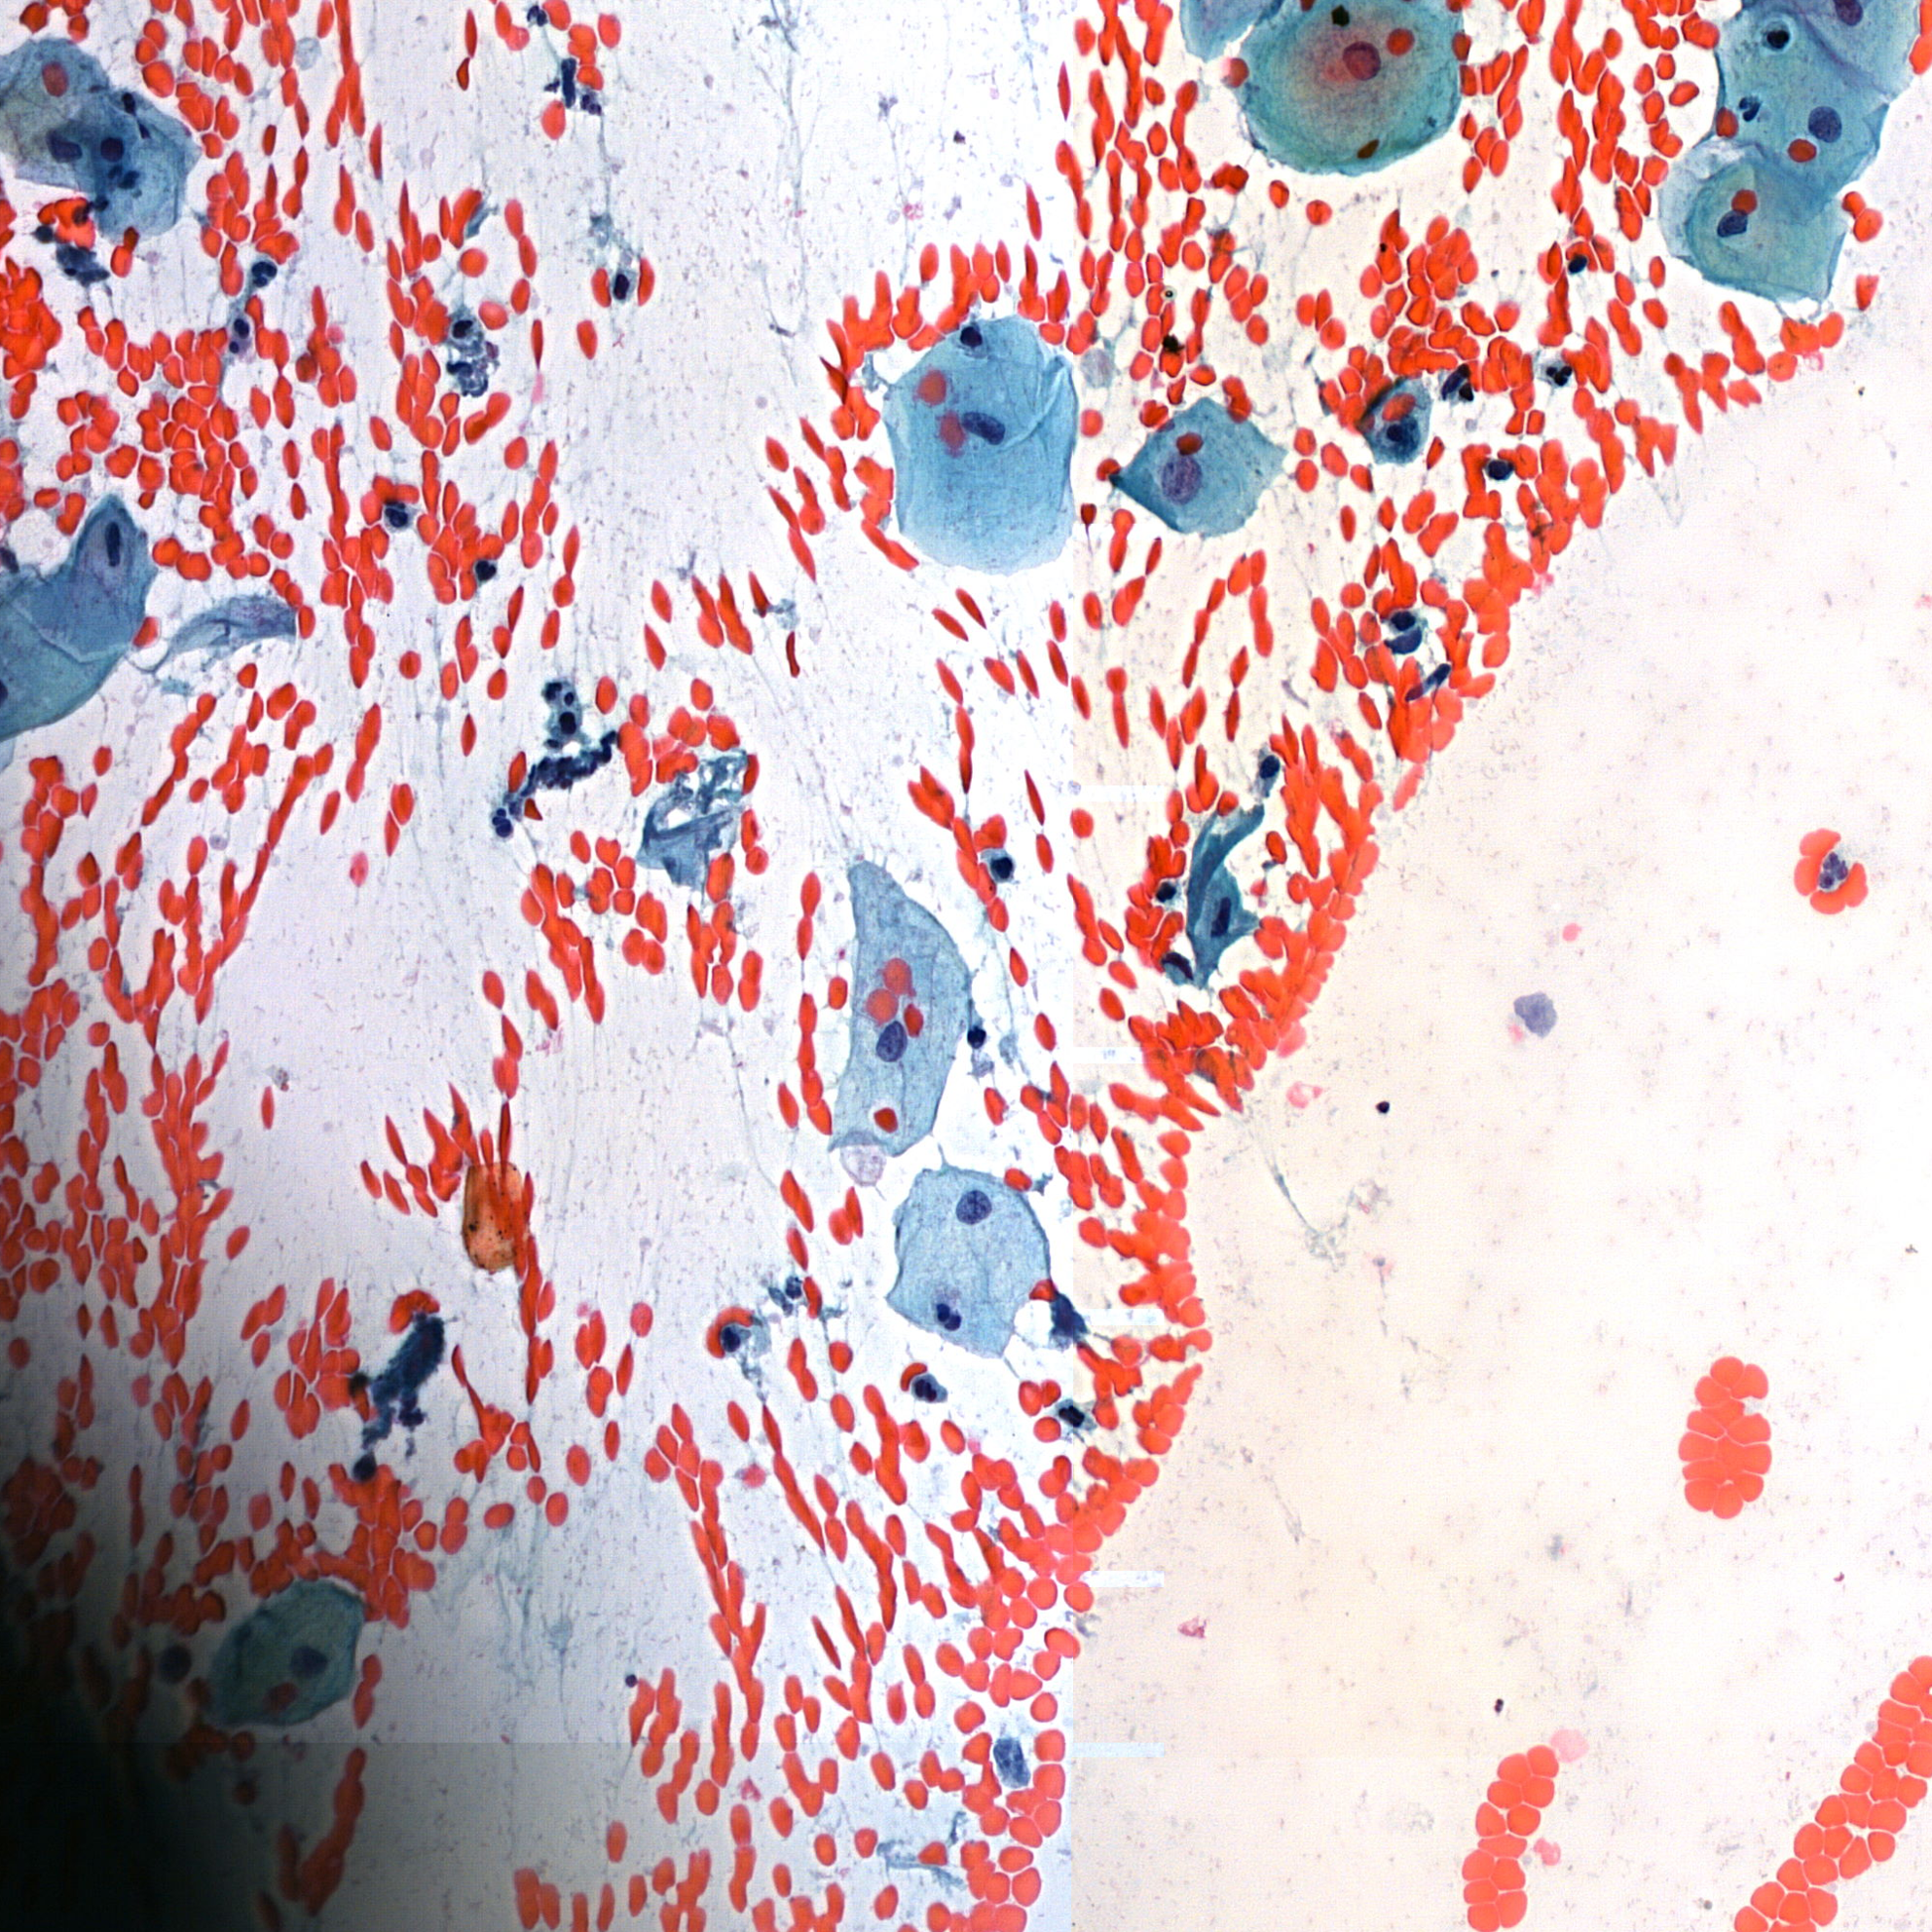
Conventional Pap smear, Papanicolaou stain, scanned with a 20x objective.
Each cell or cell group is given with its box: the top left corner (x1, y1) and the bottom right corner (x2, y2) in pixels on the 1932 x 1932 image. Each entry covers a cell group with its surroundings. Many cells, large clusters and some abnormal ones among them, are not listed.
Epithelial cell abnormality: x1=801, y1=235, x2=1170, y2=665; x1=0, y1=243, x2=369, y2=659; x1=0, y1=427, x2=244, y2=831; x1=1131, y1=782, x2=1358, y2=1015
No epithelial abnormality (NILM): x1=0, y1=0, x2=290, y2=323; x1=1024, y1=323, x2=1364, y2=623